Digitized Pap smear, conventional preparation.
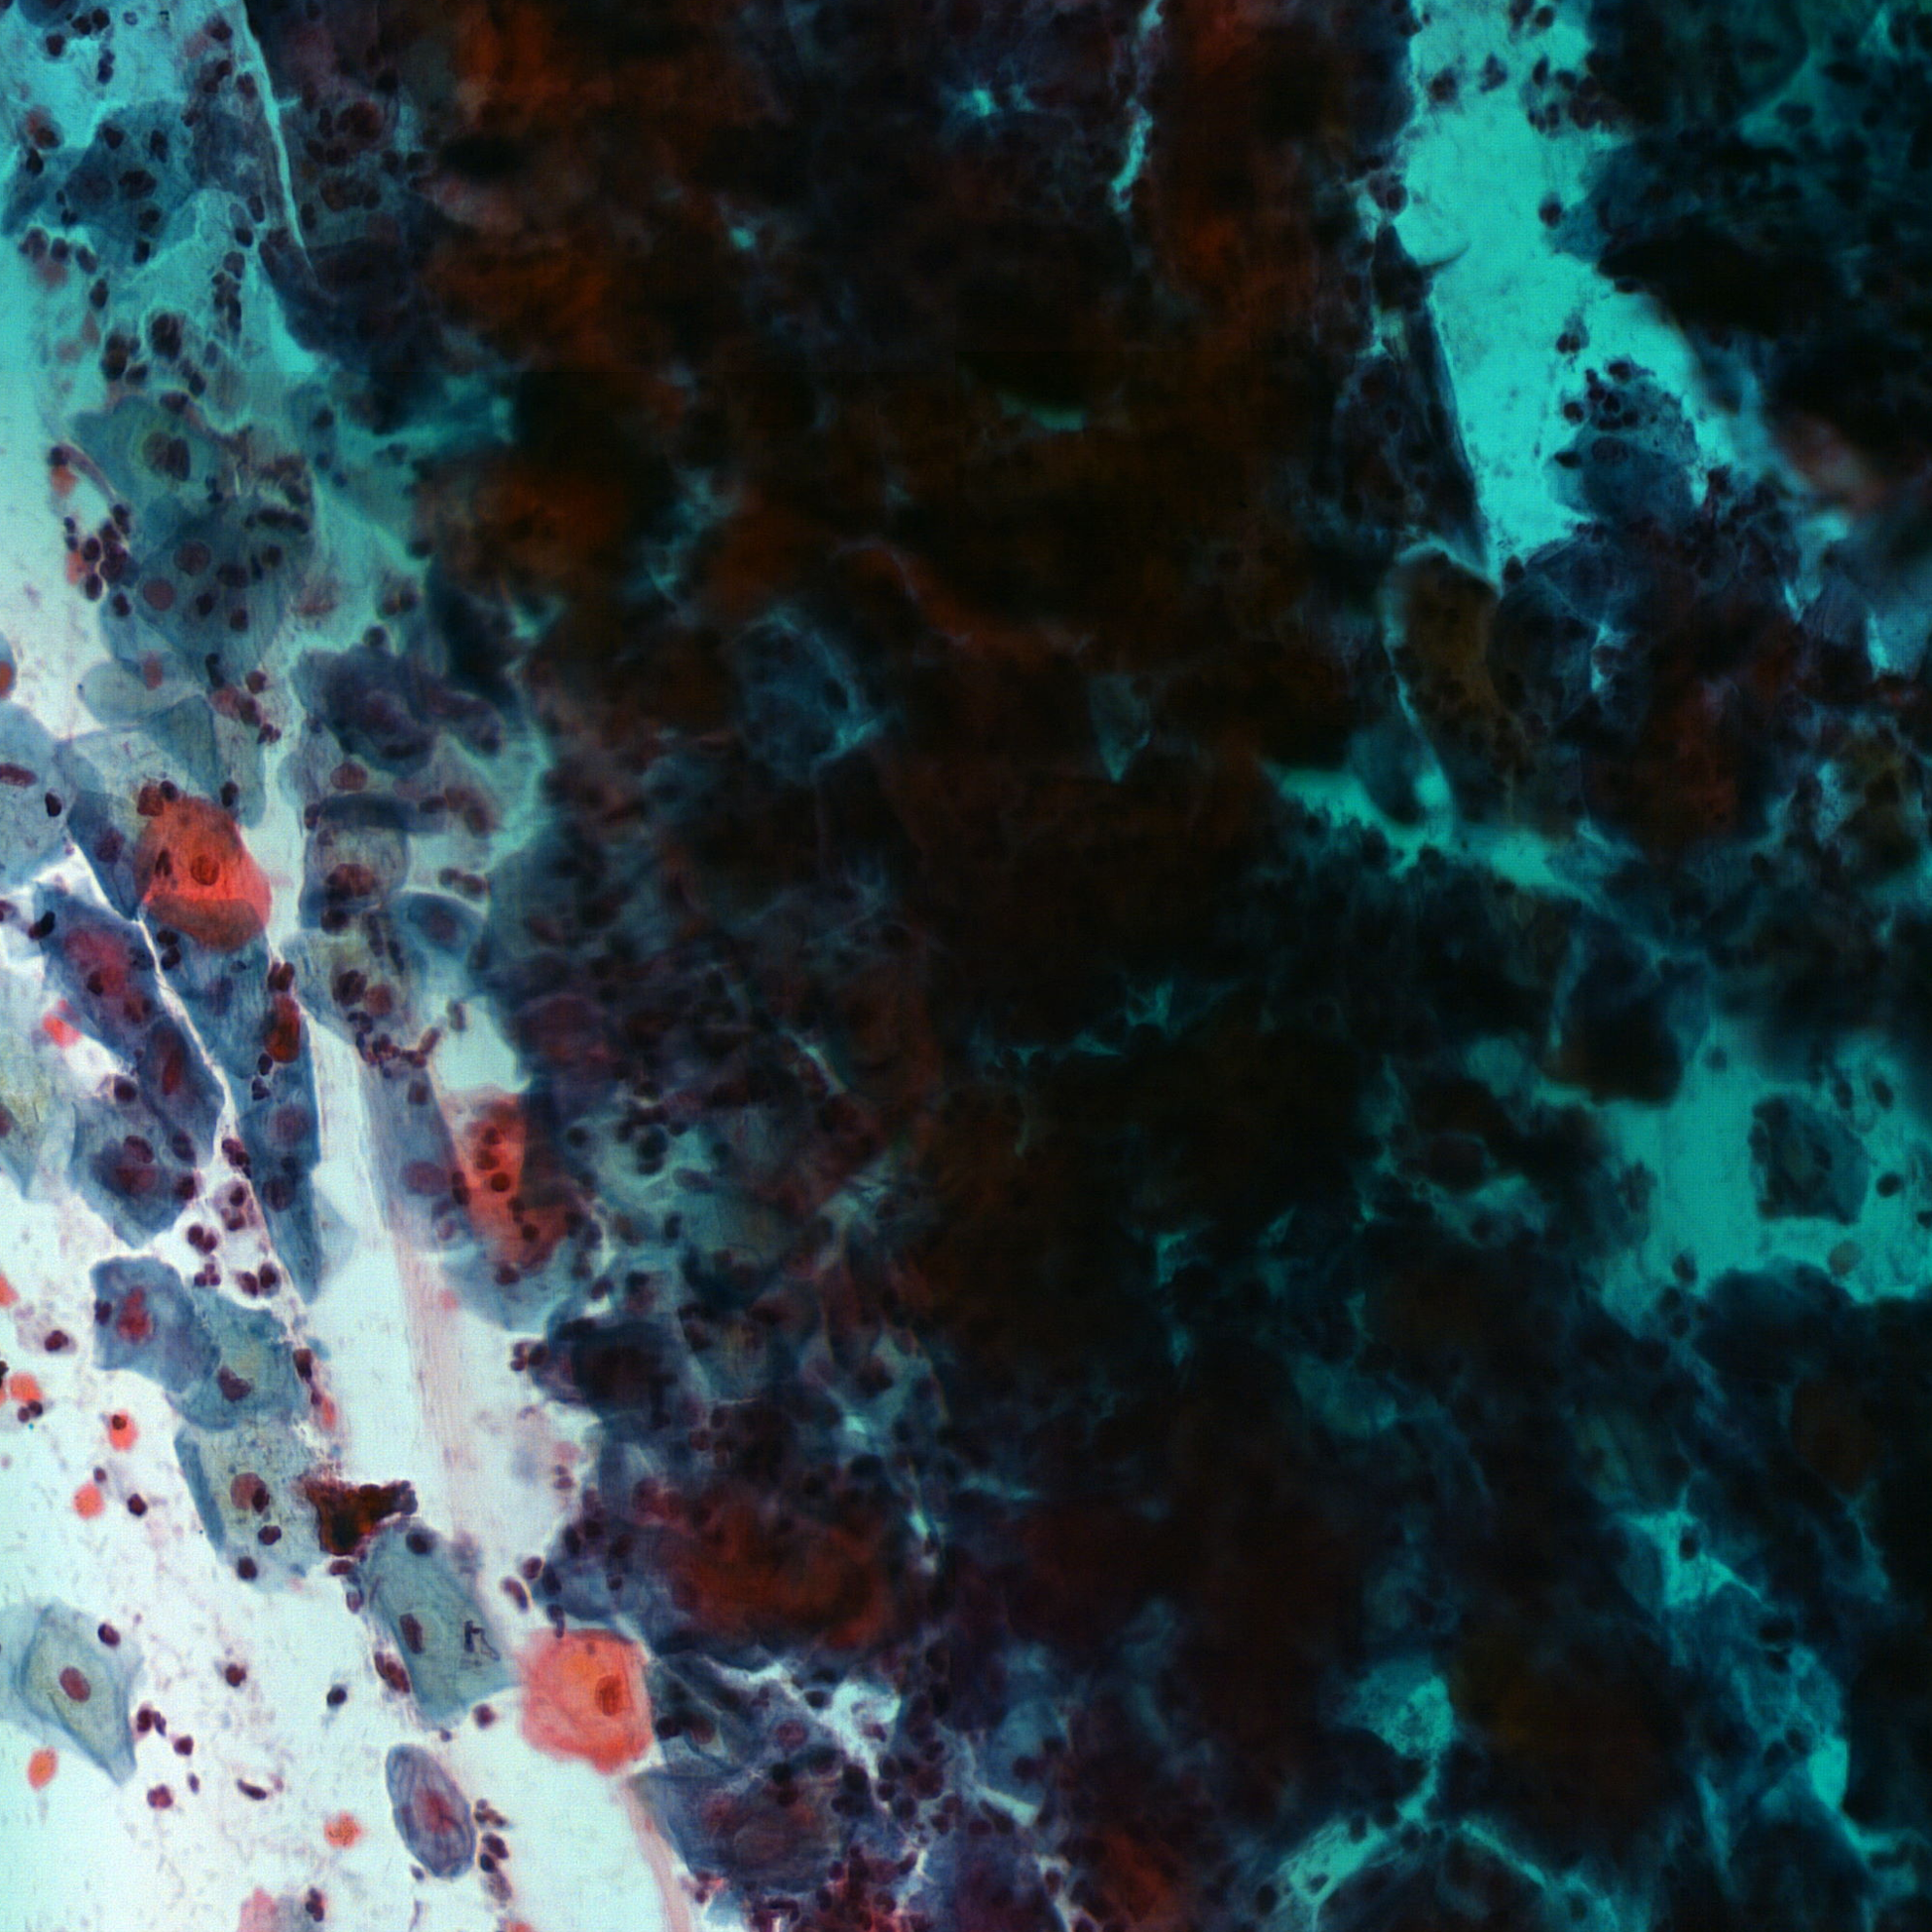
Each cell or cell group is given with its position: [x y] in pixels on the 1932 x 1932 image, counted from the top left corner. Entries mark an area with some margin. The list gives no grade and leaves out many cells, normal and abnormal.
Negative for intraepithelial lesion or malignancy (NILM) at [50 793]
Negative for intraepithelial lesion or malignancy (NILM) at [222 927]
Epithelial cell abnormality at [67 974]
Negative for intraepithelial lesion or malignancy (NILM) at [65 1681]